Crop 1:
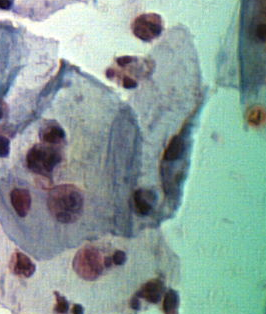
Cervical cytology (conventional smear), Papanicolaou stain.
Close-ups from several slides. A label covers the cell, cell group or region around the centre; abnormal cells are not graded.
Read as normal, NILM.
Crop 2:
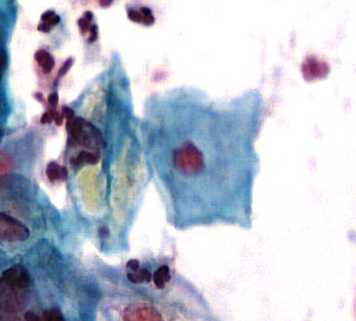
Normal, NILM.
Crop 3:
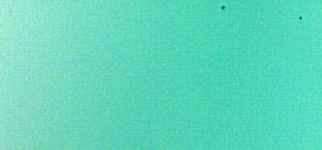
Classified as not suitable for evaluation.